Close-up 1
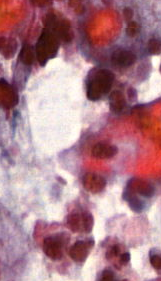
Cervical cytology (conventional smear), Papanicolaou stain.
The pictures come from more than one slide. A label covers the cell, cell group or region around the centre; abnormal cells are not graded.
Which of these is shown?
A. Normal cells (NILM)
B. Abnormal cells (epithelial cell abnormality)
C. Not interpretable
C. Not interpretable
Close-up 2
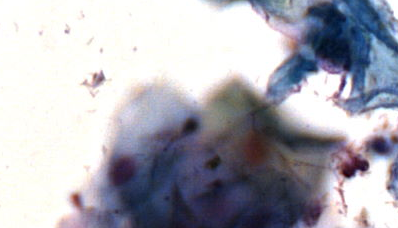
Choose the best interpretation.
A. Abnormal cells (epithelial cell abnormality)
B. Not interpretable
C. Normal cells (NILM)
B. Not interpretable
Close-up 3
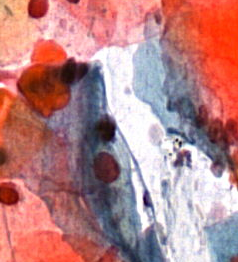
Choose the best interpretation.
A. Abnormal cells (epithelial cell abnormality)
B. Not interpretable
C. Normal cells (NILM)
B. Not interpretable